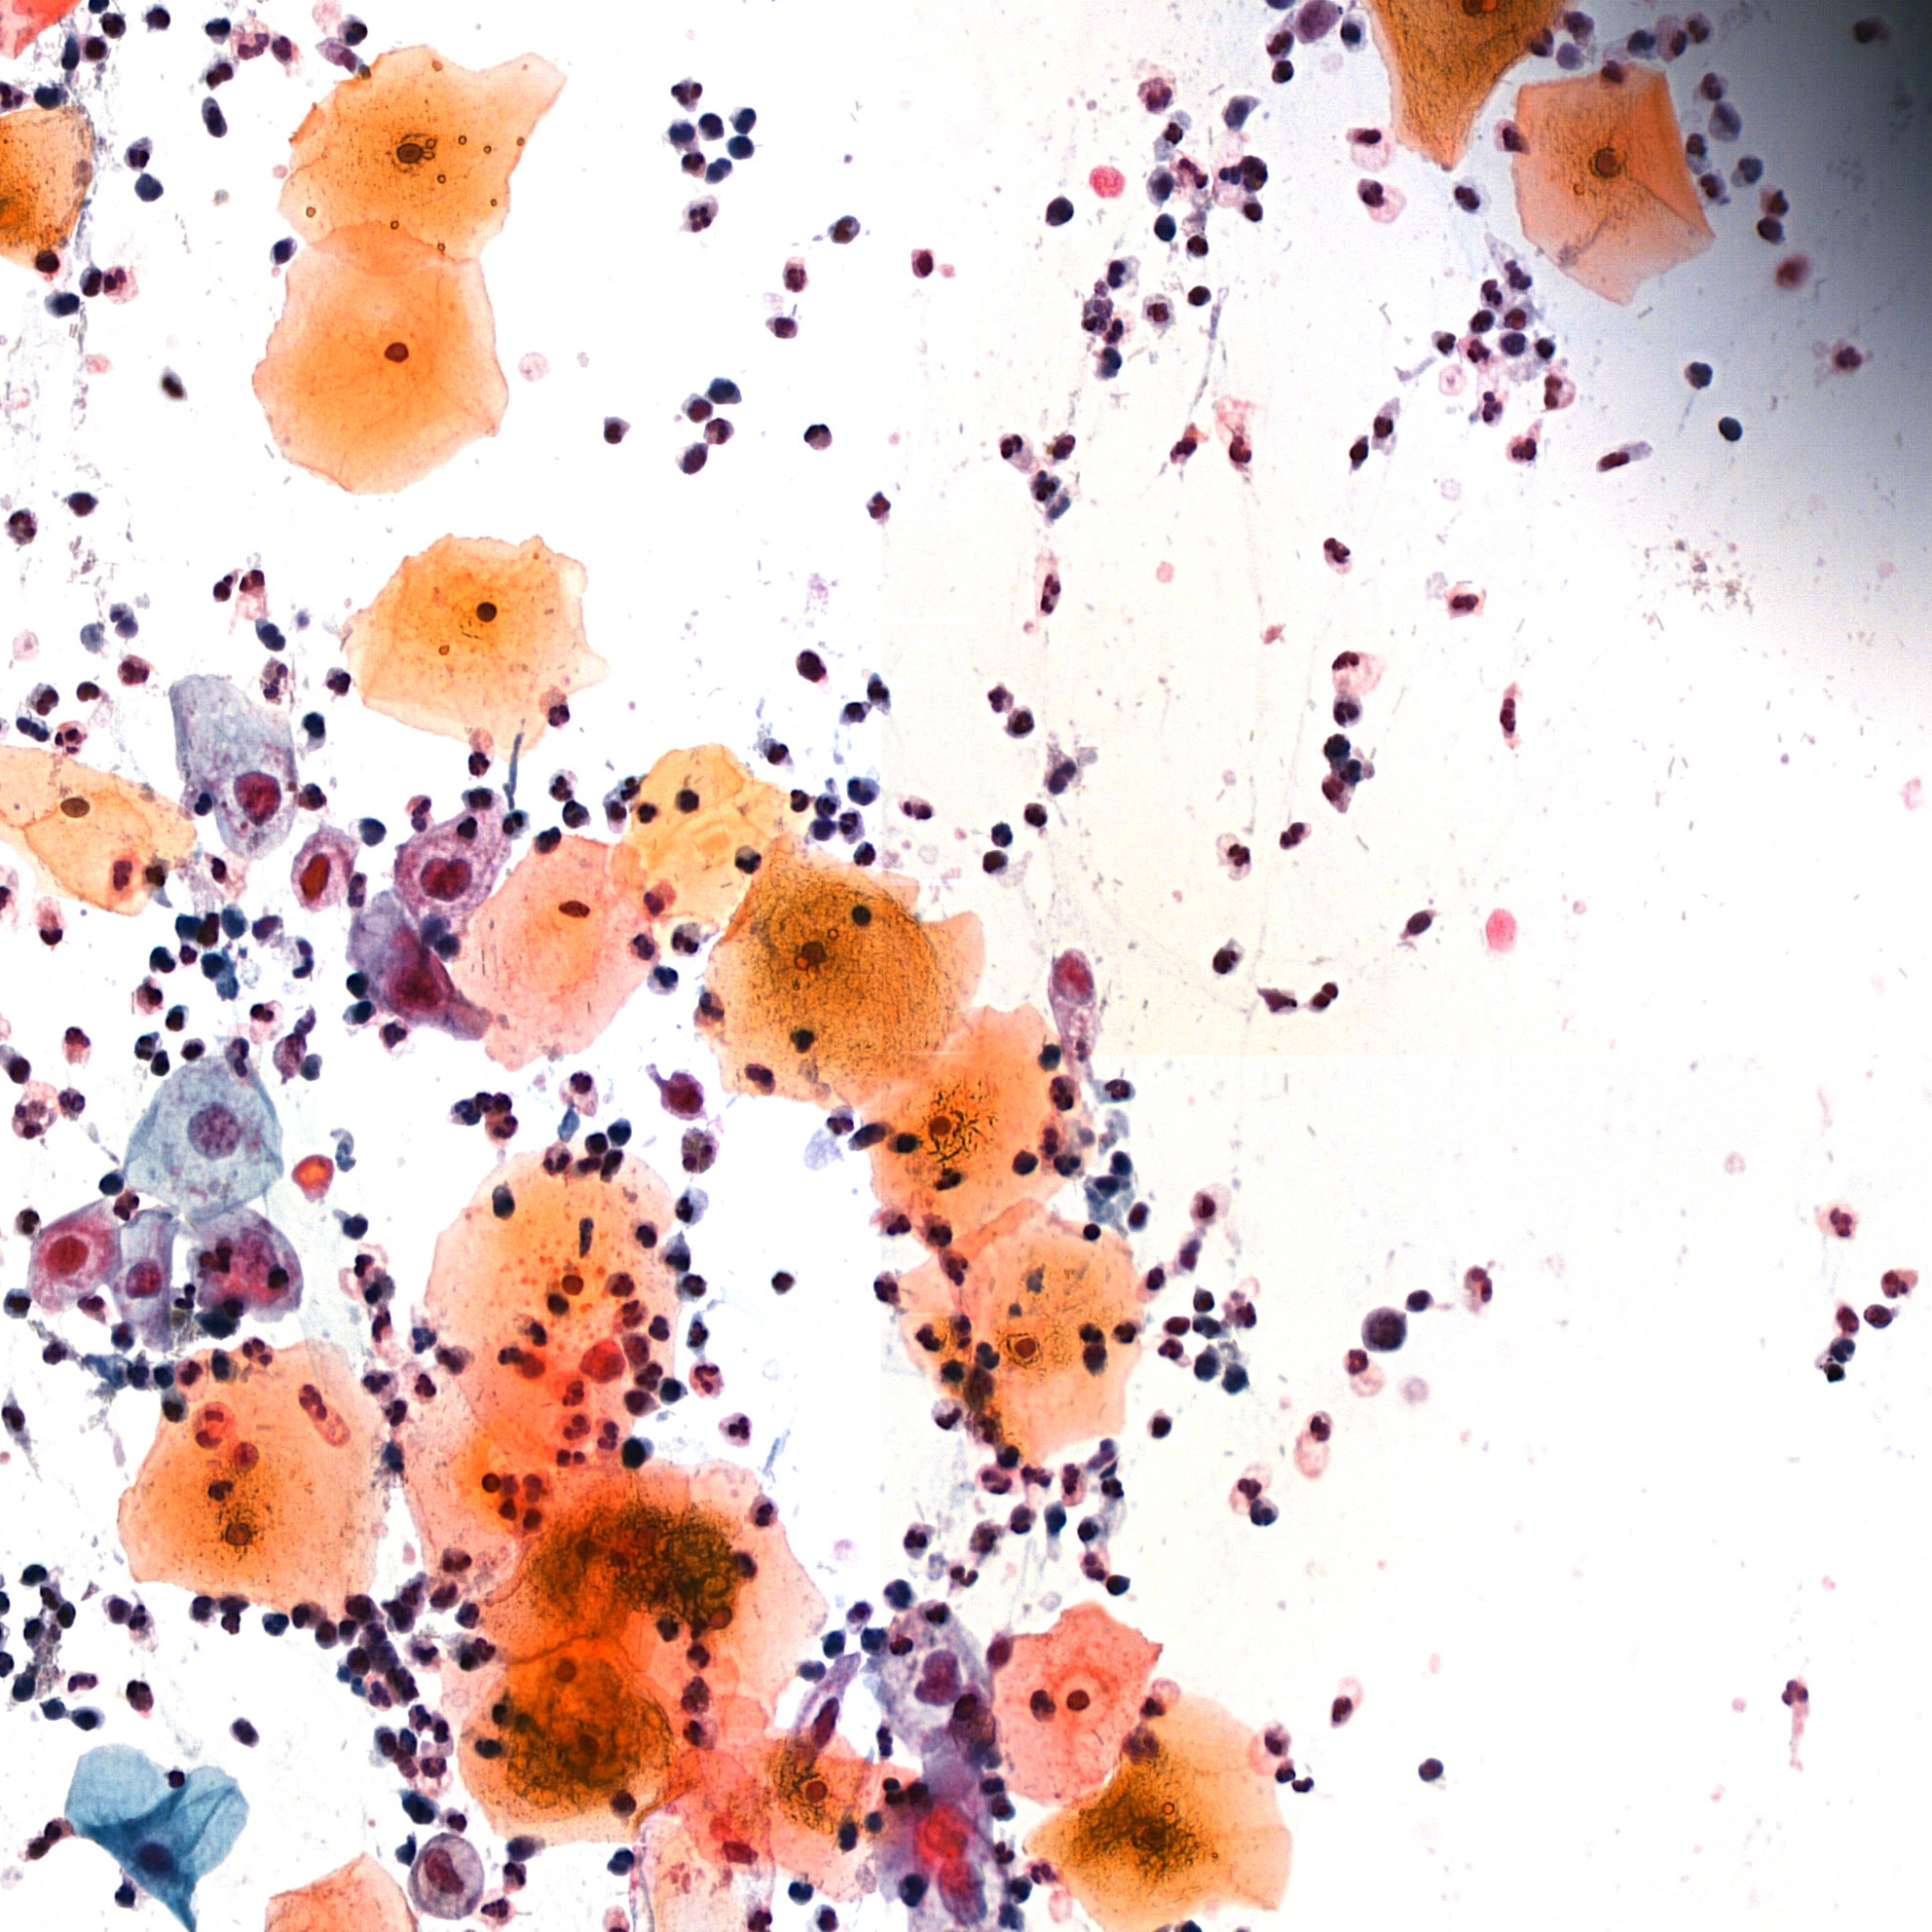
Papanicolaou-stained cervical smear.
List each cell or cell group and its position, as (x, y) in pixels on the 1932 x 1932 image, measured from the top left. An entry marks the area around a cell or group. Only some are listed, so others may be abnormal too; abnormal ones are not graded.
- (1614, 185): normal cells (NILM)
- (469, 655): normal cells (NILM)
- (202, 1125): abnormal cells (epithelial cell abnormality)
- (124, 1267): abnormal cells (epithelial cell abnormality)
- (170, 1818): normal cells (NILM)